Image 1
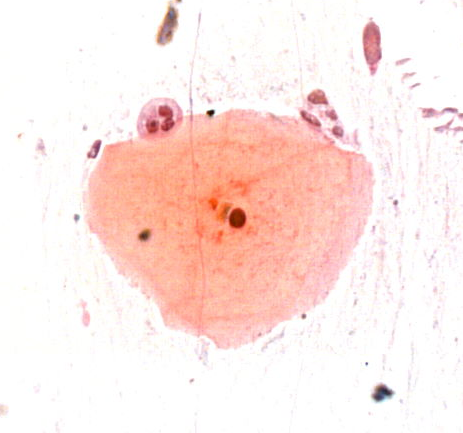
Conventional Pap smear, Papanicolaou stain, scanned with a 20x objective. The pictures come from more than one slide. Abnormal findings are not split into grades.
Interpretation: normal, NILM.
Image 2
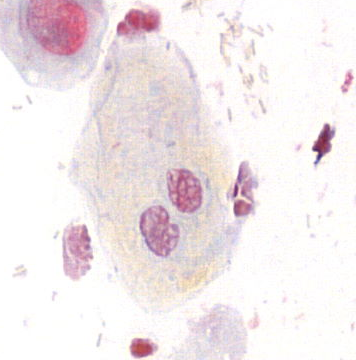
Classified as epithelial cell abnormality.
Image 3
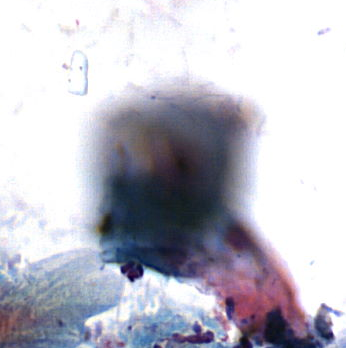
Classified as not interpretable.
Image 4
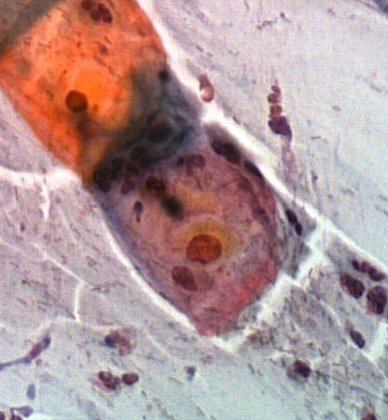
Classified as normal, NILM.
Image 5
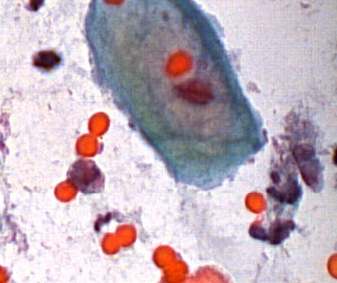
Classified as normal, NILM.